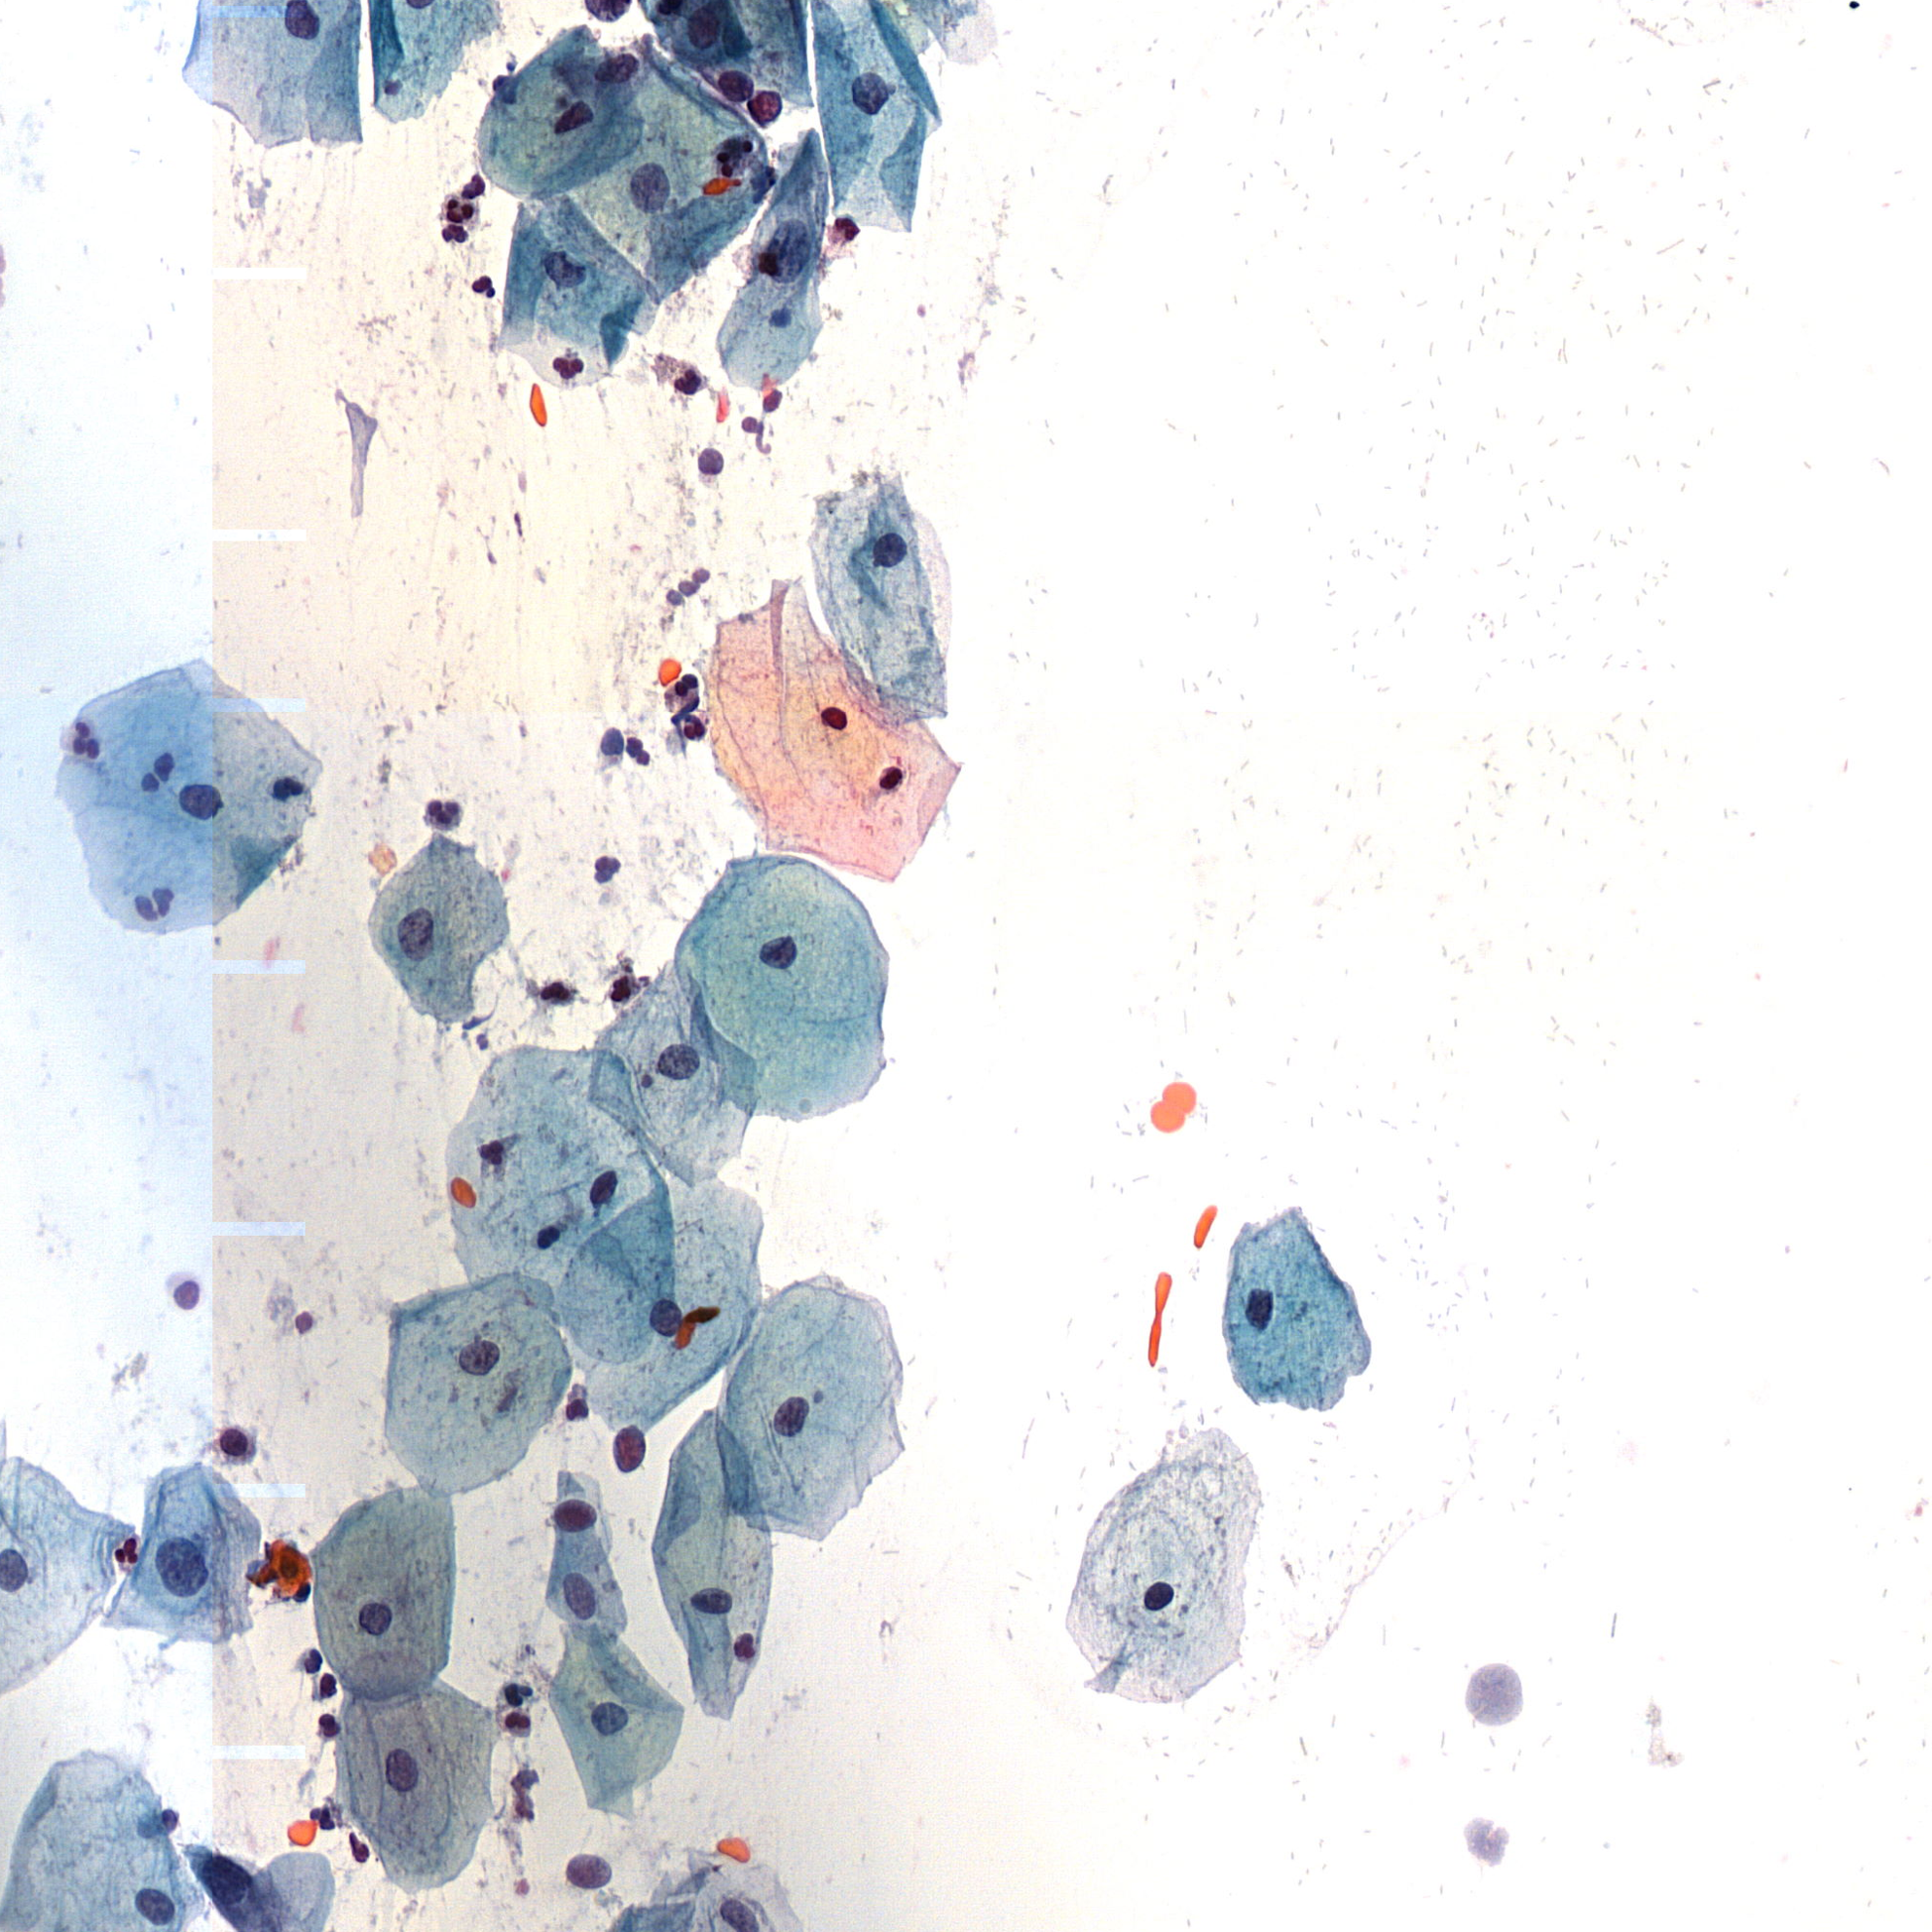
Digitized Pap smear, conventional preparation.
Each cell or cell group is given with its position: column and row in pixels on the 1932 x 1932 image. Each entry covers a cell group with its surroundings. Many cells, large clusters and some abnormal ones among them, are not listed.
- column 828, row 730: normal cells (NILM)
- column 181, row 797: normal cells (NILM)
- column 444, row 928: epithelial cell abnormality
- column 737, row 990: normal cells (NILM)
- column 1292, row 1312: normal cells (NILM)
- column 576, row 1587: epithelial cell abnormality
- column 395, row 1675: normal cells (NILM)